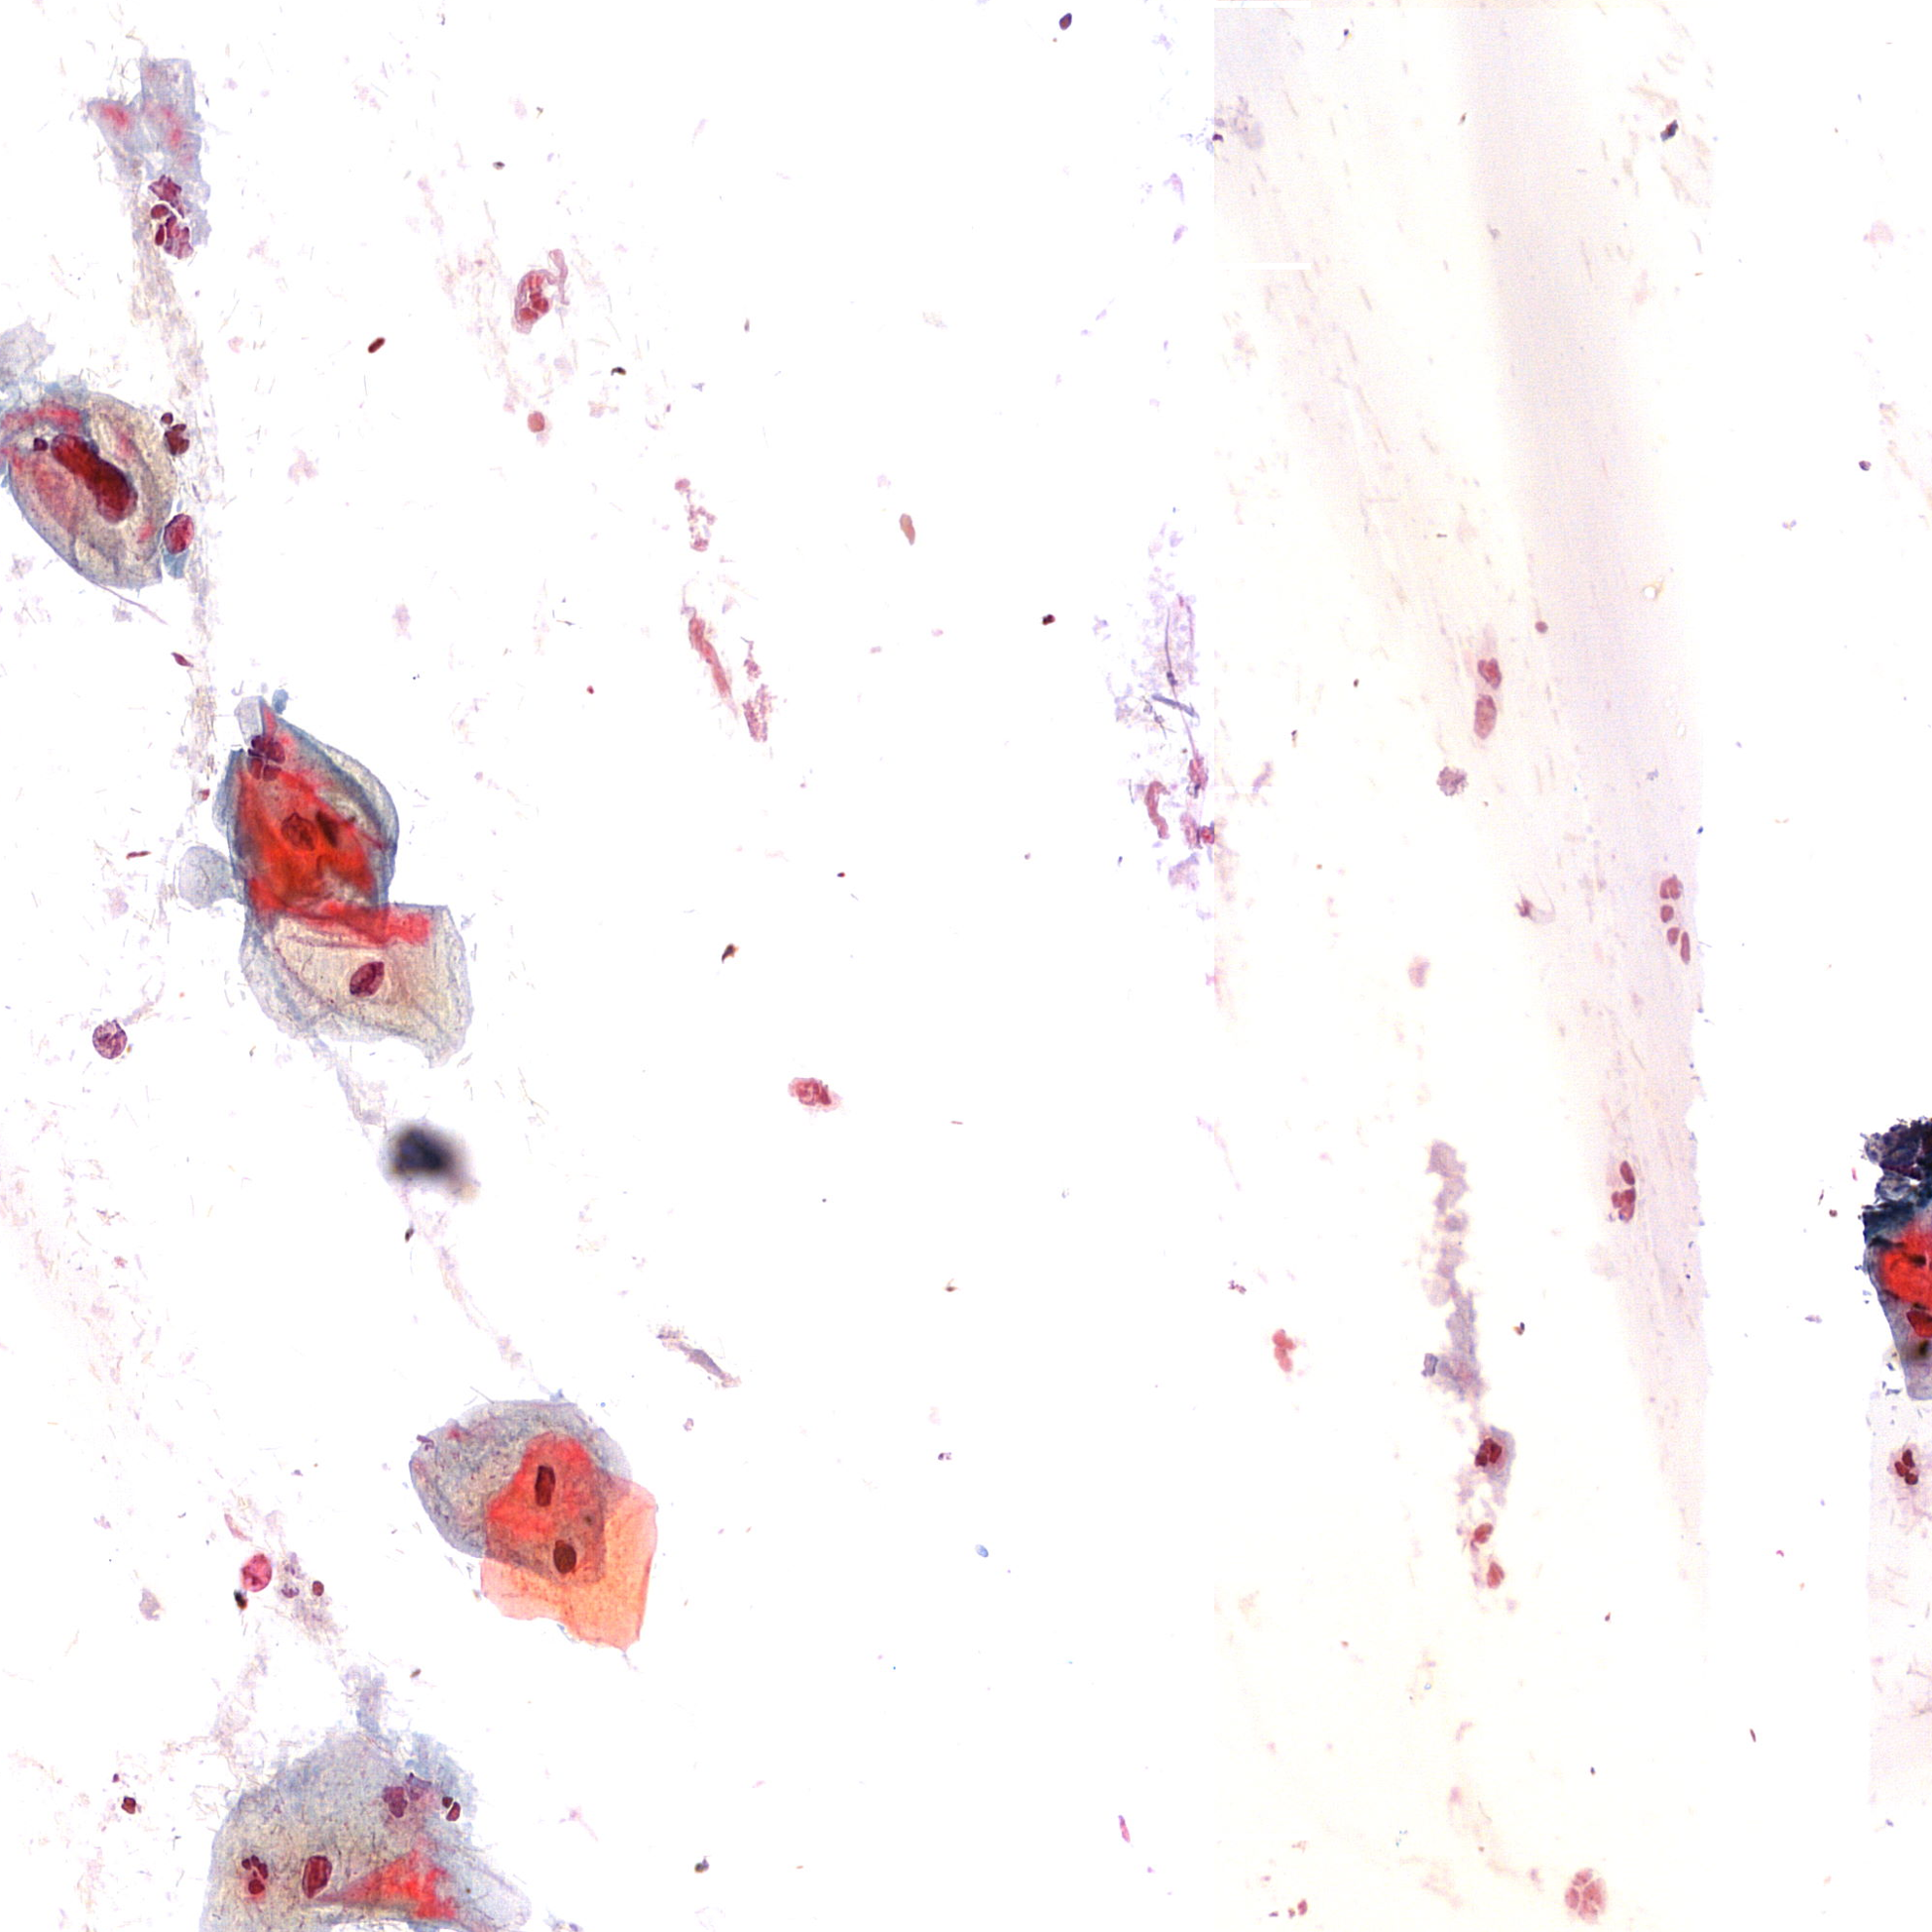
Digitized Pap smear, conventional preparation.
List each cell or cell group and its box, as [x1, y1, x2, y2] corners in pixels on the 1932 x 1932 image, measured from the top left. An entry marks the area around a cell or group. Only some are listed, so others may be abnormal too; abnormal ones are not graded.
1. Abnormal epithelial cells: [0, 303, 263, 668]